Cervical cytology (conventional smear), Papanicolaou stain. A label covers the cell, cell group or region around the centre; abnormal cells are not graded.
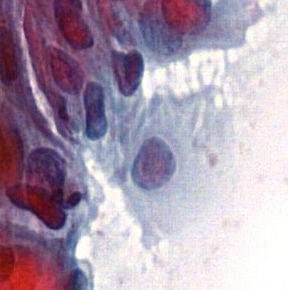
{"screening_result": "abnormal cells (epithelial cell abnormality)"}